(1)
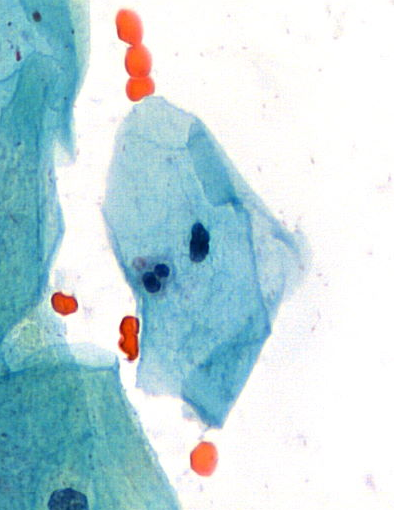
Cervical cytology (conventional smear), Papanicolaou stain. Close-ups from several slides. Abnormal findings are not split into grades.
Screening result: normal cells (NILM)
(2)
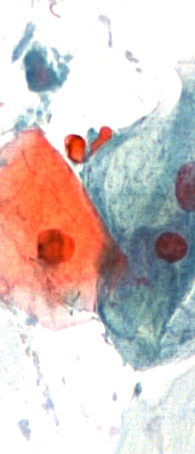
Screening result: normal cells (NILM)
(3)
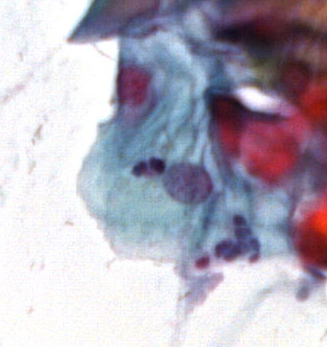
Screening result: not interpretable
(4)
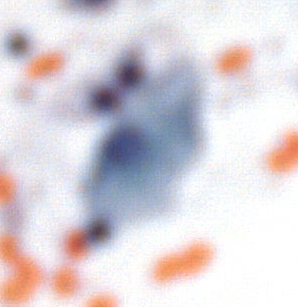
Screening result: not interpretable